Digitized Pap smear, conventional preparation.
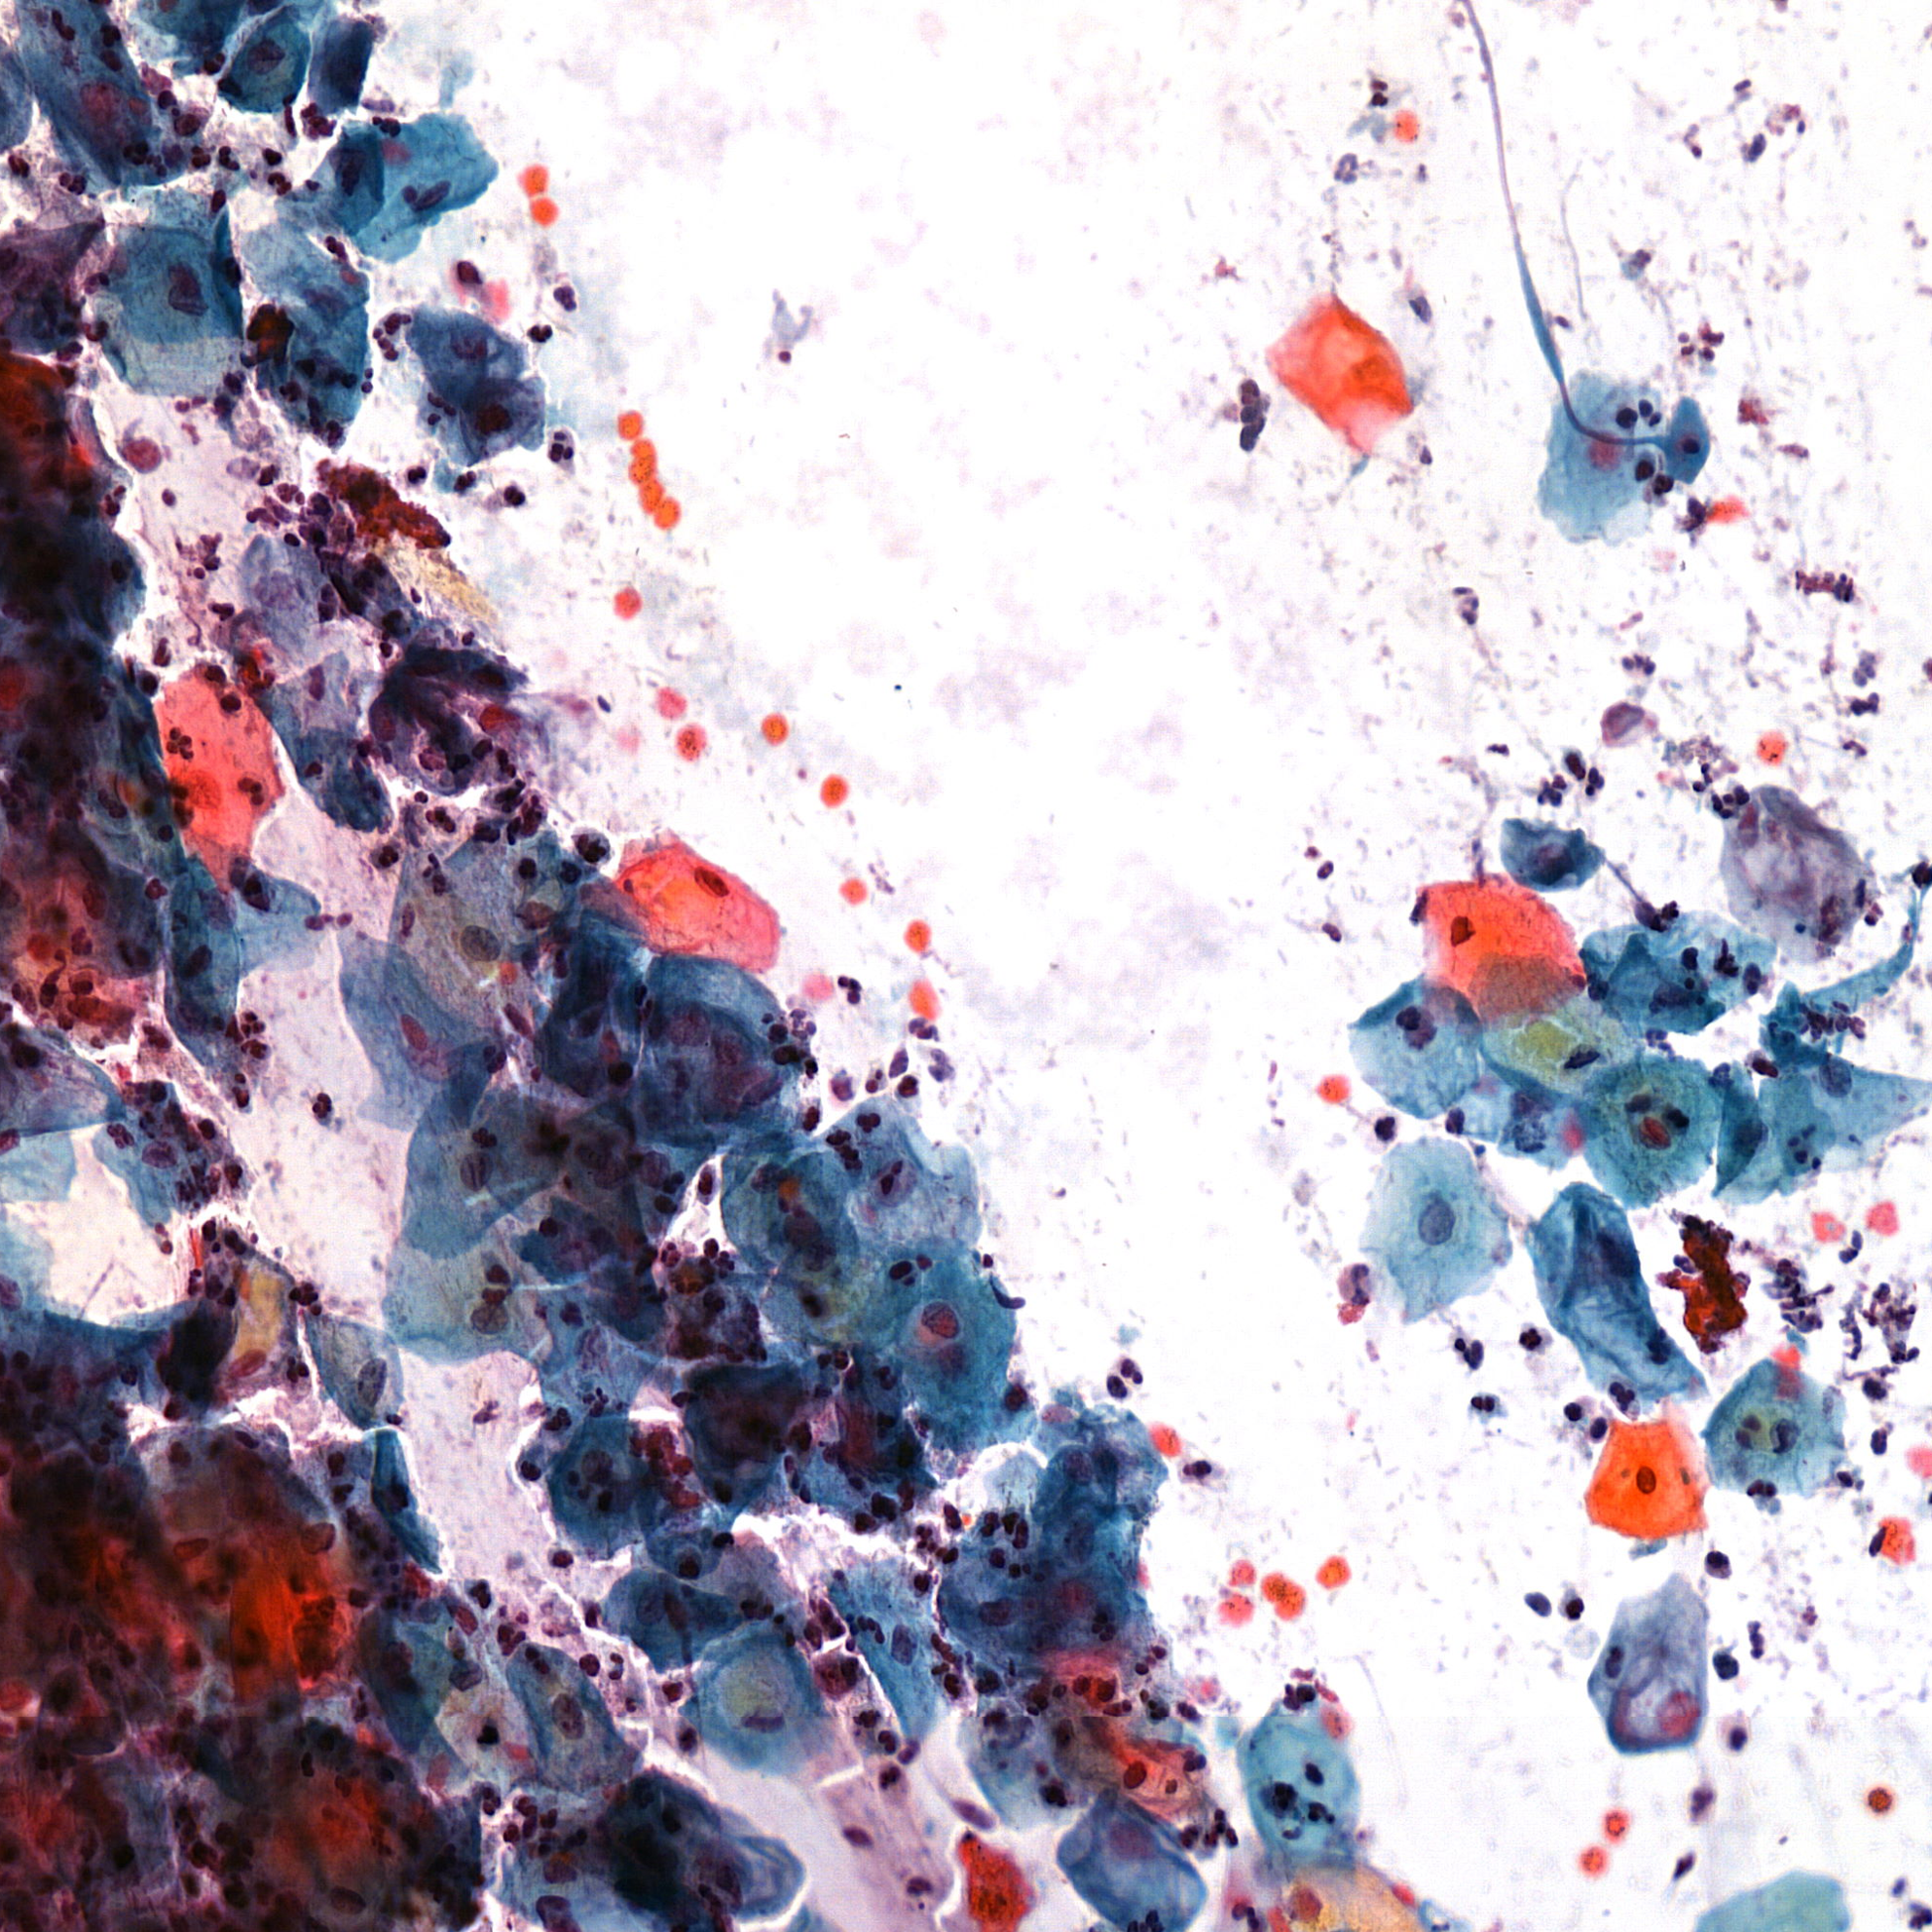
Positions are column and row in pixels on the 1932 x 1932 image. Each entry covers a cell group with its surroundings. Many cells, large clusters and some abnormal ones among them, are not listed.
1. Normal cells (NILM): column 272, row 51
2. Normal cells (NILM): column 479, row 386
3. Normal cells (NILM): column 1626, row 456
4. Abnormal cells (epithelial cell abnormality): column 771, row 1043
5. Not interpretable: column 44, row 1121
6. Normal cells (NILM): column 1437, row 1228
7. Normal cells (NILM): column 449, row 1269
8. Normal cells (NILM): column 905, row 1269
9. Normal cells (NILM): column 224, row 1322
10. Normal cells (NILM): column 1773, row 1431
11. Normal cells (NILM): column 730, row 1658
12. Normal cells (NILM): column 894, row 1660
13. Normal cells (NILM): column 1305, row 1765